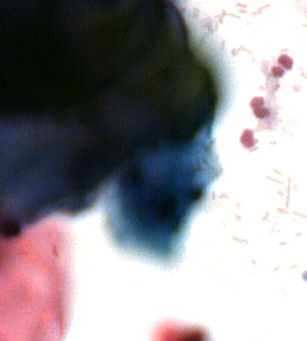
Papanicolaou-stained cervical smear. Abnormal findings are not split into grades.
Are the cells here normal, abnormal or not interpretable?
Seen here: unsuitable for assessment.